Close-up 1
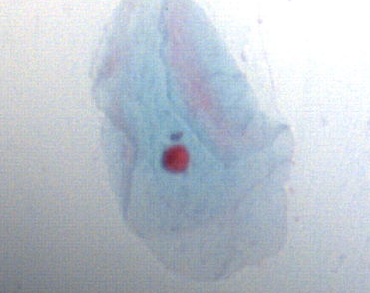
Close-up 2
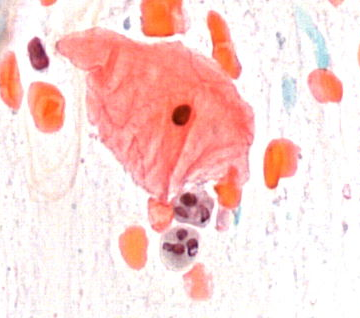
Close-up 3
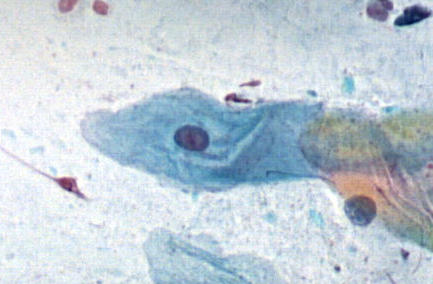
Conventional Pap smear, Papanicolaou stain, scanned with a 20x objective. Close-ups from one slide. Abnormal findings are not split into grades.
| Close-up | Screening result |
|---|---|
| 1 | no epithelial abnormality (NILM) |
| 2 | no epithelial abnormality (NILM) |
| 3 | no epithelial abnormality (NILM) |